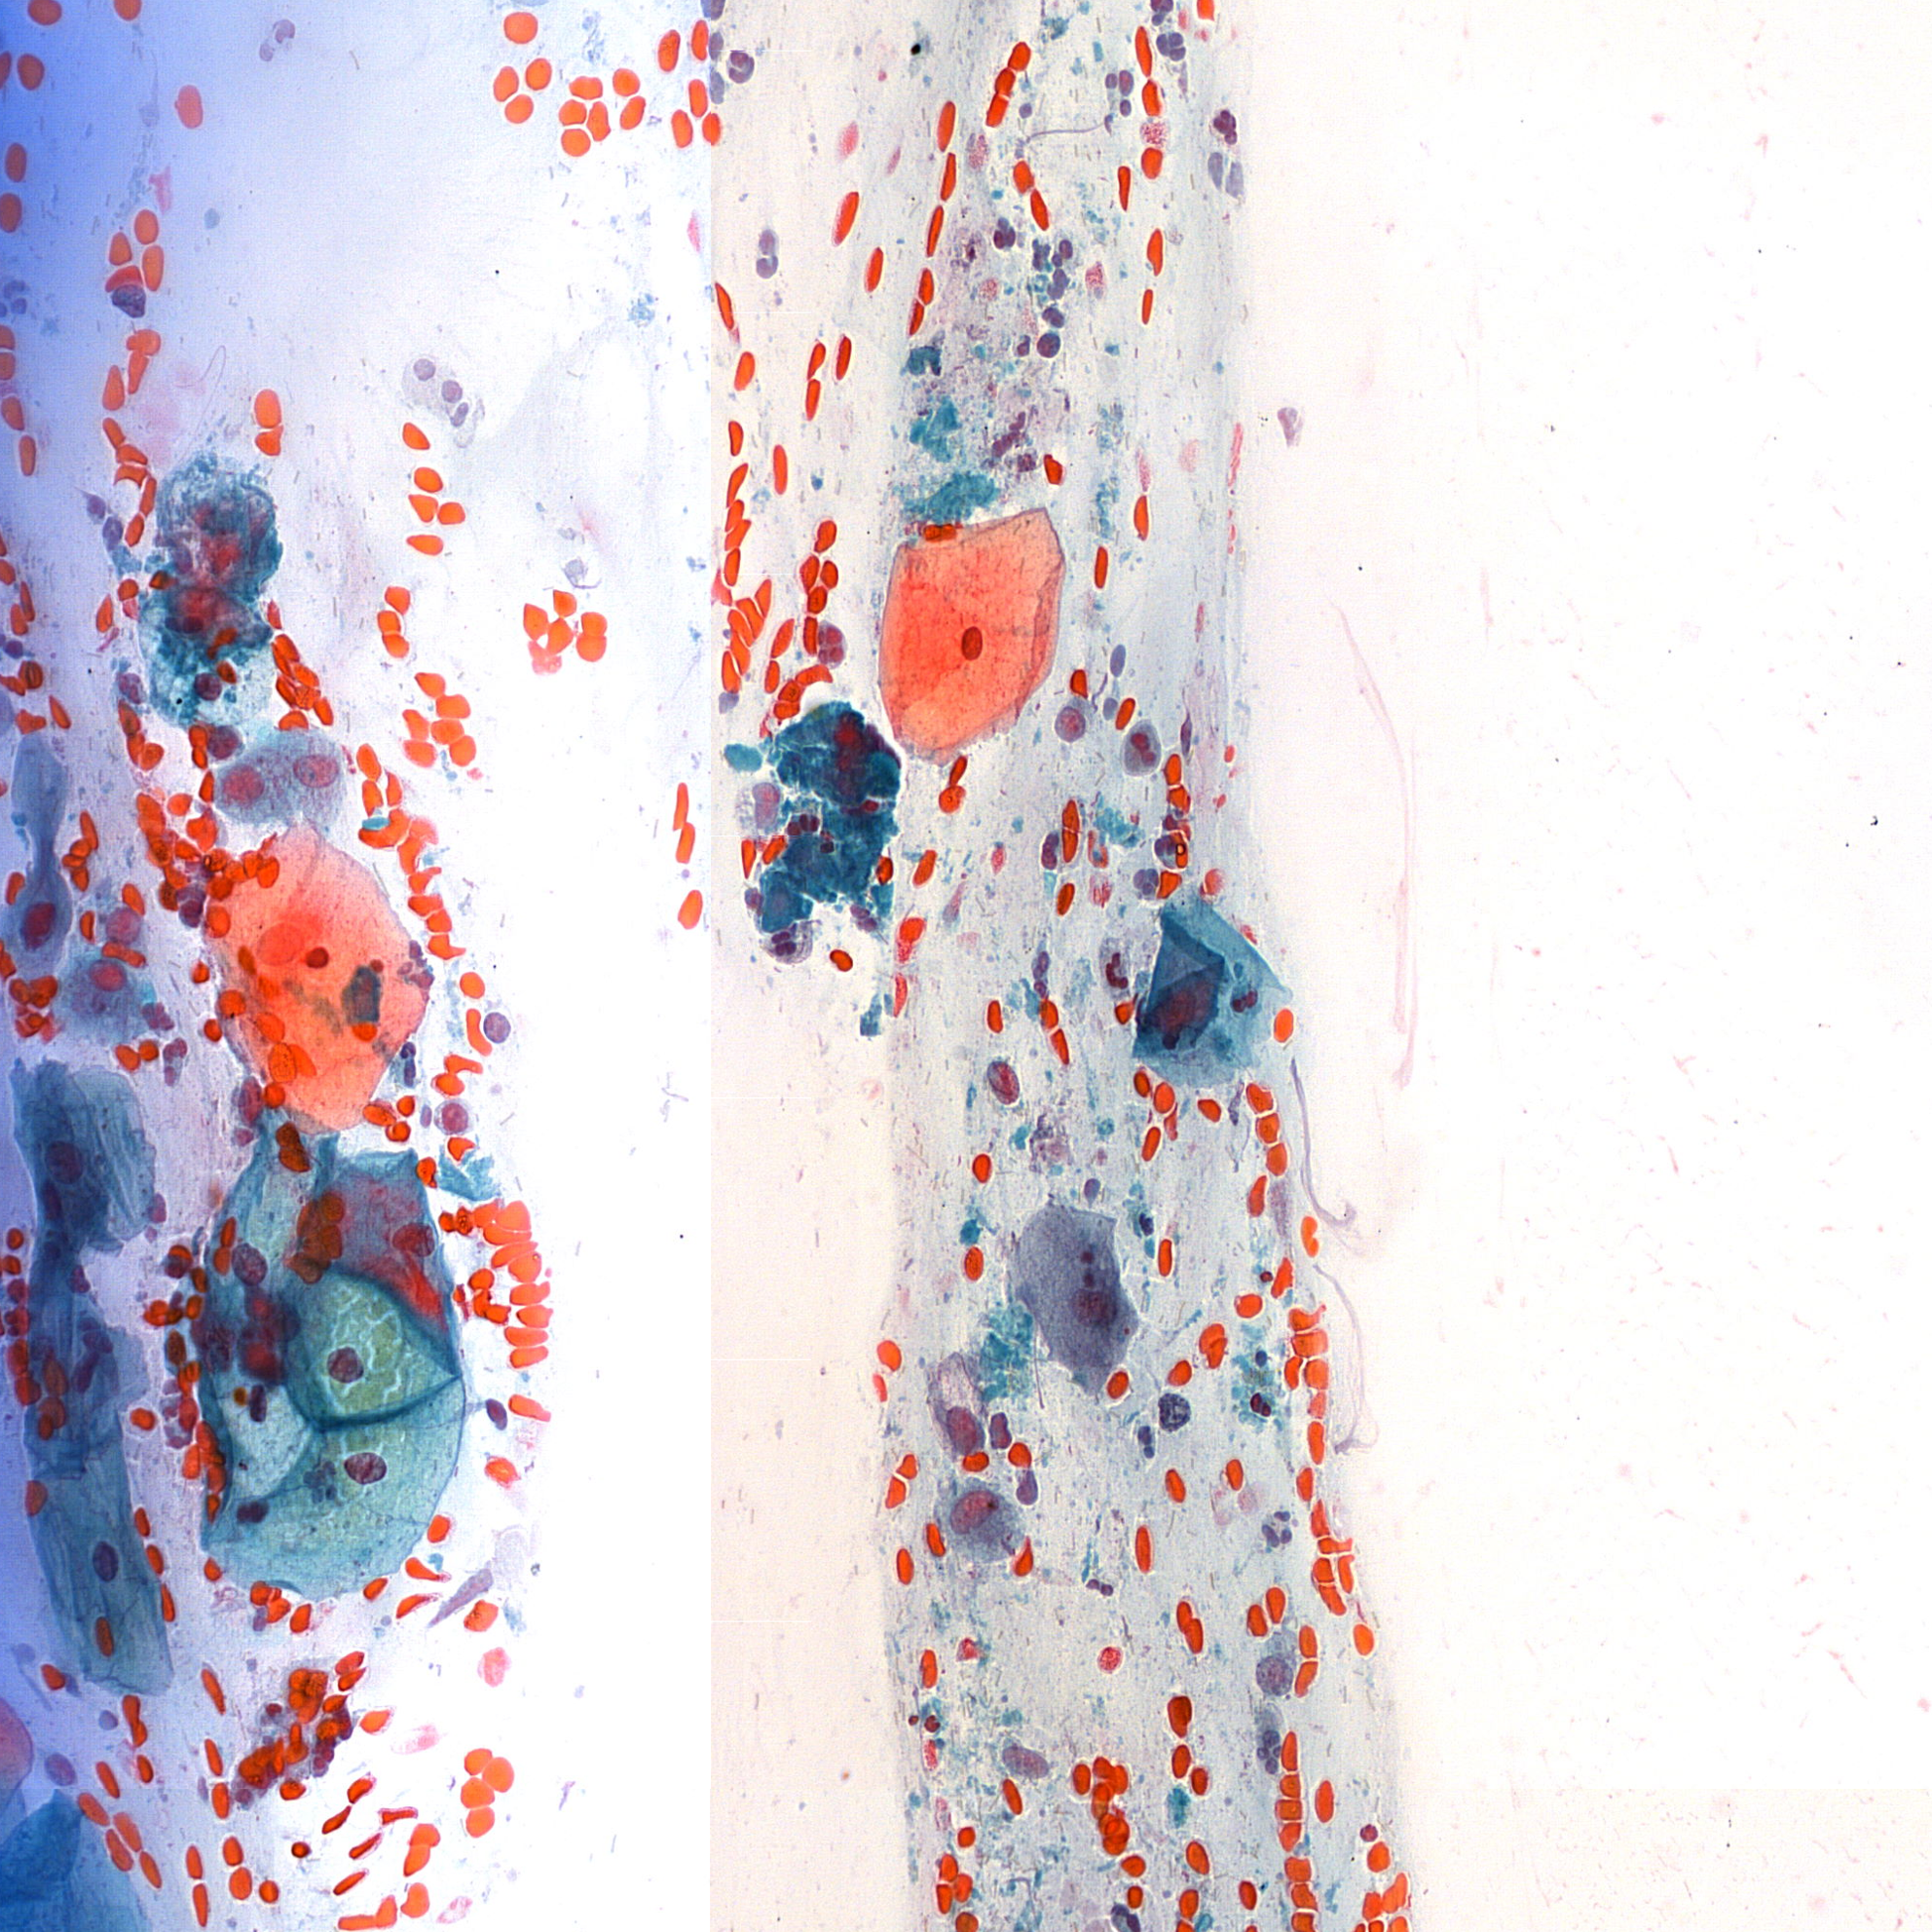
Conventional Pap smear, Papanicolaou stain, scanned with a 20x objective.
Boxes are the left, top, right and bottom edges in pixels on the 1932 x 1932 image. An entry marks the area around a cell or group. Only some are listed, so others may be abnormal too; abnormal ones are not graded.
Negative for intraepithelial lesion or malignancy (NILM): left=110, top=1244, right=562, bottom=1696; left=0, top=1237, right=273, bottom=1793